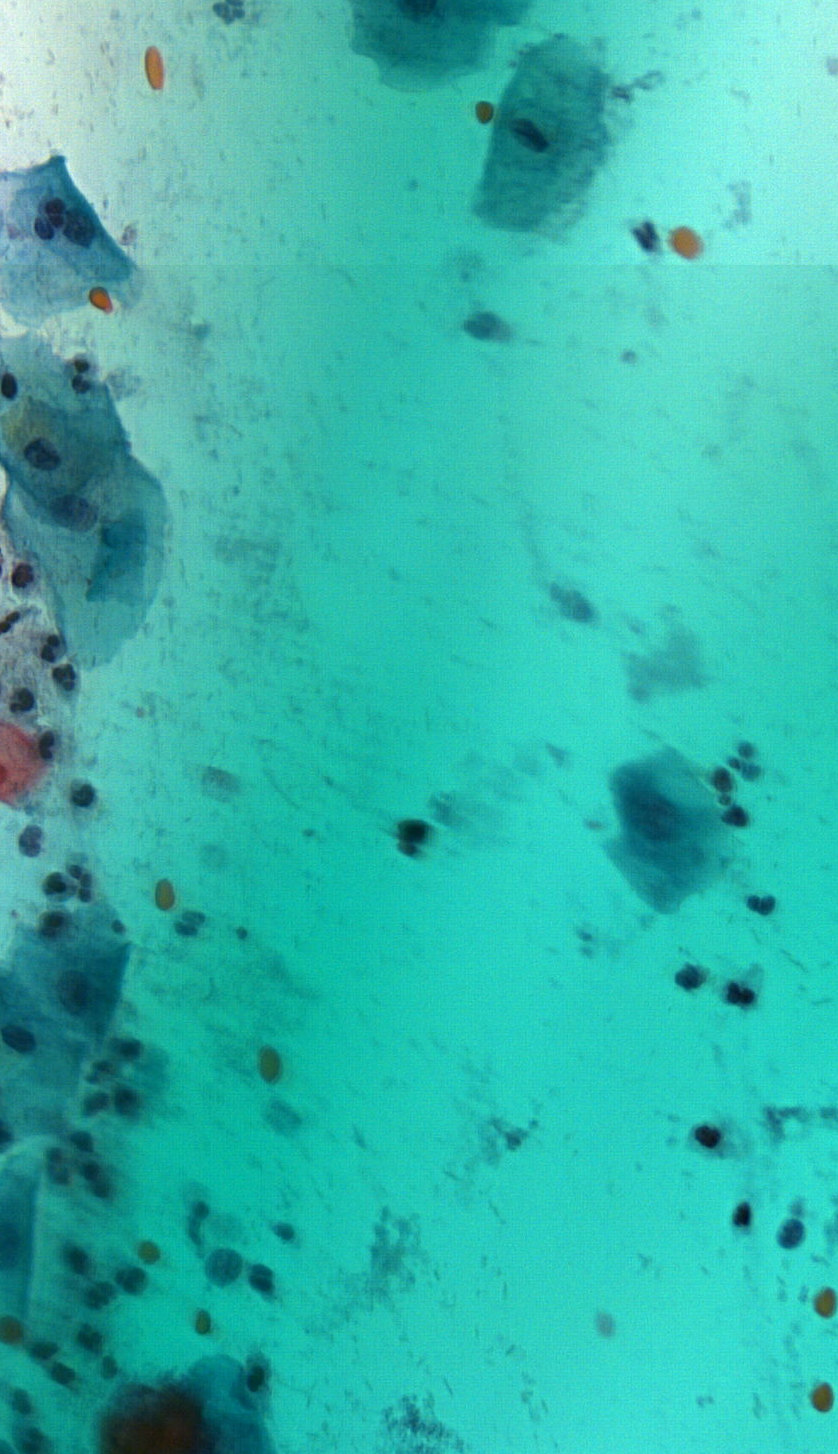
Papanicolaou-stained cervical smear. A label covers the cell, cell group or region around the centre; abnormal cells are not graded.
Classified as unsuitable for assessment.